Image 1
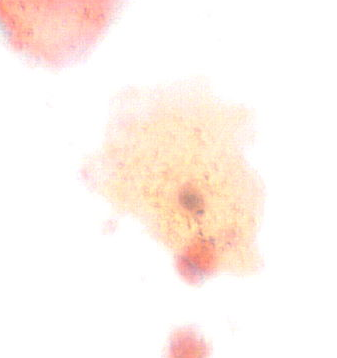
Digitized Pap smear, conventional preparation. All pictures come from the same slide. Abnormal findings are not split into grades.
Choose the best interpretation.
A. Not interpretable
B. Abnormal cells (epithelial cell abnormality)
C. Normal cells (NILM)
A. Not interpretable
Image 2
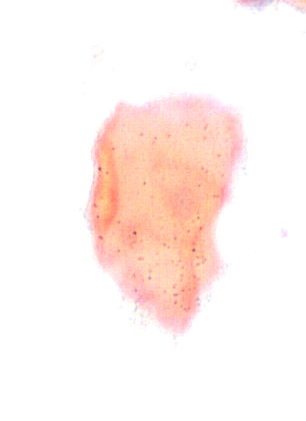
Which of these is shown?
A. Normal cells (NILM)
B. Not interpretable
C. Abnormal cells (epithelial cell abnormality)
B. Not interpretable
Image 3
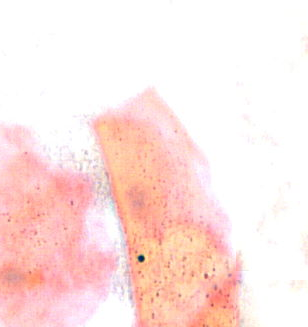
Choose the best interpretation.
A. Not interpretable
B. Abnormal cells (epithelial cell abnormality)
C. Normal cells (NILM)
A. Not interpretable